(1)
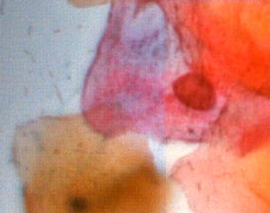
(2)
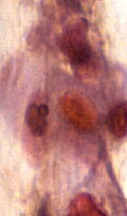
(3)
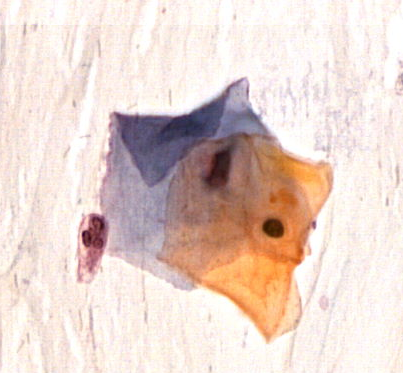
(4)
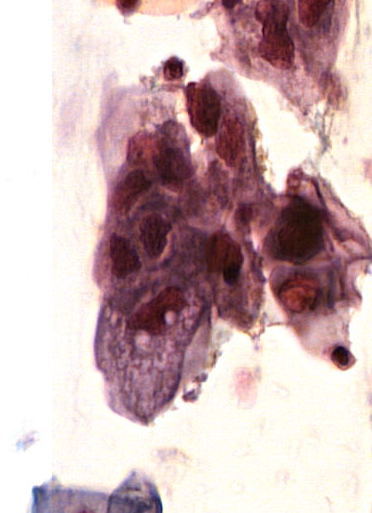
Conventional Pap smear, Papanicolaou stain, scanned with a 20x objective.
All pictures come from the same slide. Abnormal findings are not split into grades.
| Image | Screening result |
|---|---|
| 1 | abnormal epithelial cells |
| 2 | no epithelial abnormality (NILM) |
| 3 | no epithelial abnormality (NILM) |
| 4 | abnormal epithelial cells |